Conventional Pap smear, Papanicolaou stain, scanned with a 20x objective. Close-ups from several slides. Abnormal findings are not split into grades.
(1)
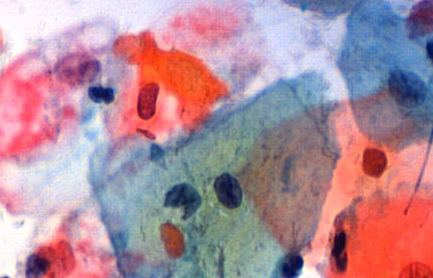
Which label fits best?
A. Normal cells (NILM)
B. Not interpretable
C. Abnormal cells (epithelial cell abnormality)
A. Normal cells (NILM)
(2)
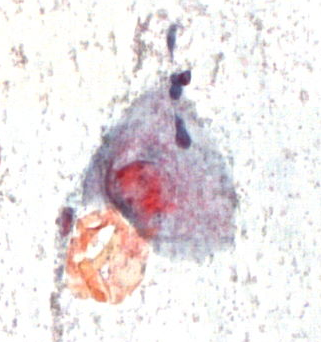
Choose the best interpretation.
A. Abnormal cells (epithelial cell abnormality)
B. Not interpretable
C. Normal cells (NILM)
B. Not interpretable
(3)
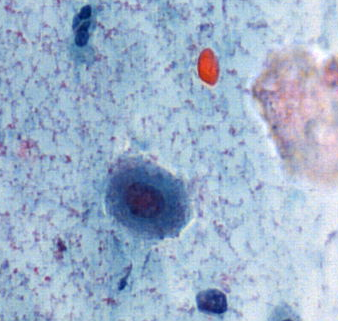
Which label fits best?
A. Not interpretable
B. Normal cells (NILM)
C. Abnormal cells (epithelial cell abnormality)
B. Normal cells (NILM)